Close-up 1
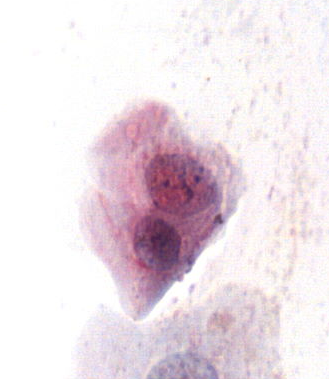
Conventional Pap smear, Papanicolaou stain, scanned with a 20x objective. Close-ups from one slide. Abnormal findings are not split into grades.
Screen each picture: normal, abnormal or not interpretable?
Epithelial cell abnormality.
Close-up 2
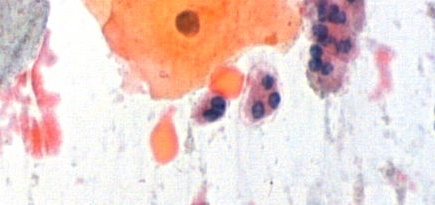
Seen here: normal, NILM.
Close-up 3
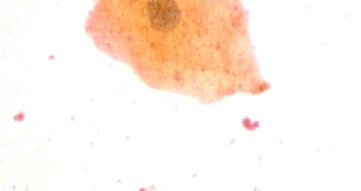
Seen here: normal, NILM.
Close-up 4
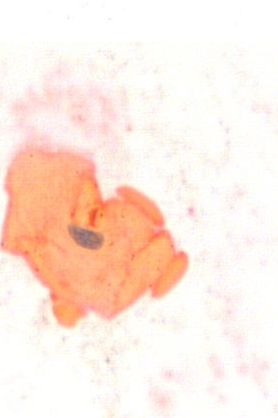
Normal, NILM.